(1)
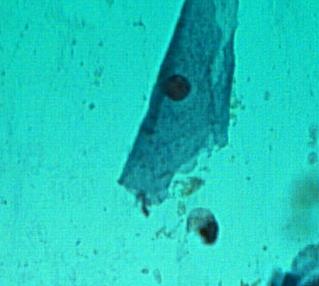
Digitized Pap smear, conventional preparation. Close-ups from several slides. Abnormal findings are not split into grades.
Seen here: normal cells (NILM).
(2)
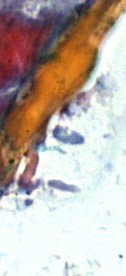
Read as unsuitable for assessment.
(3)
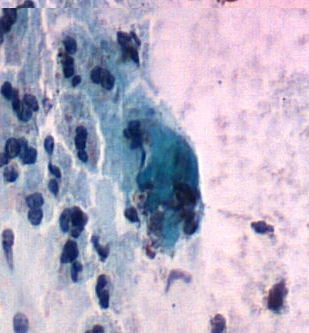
Interpretation: unsuitable for assessment.
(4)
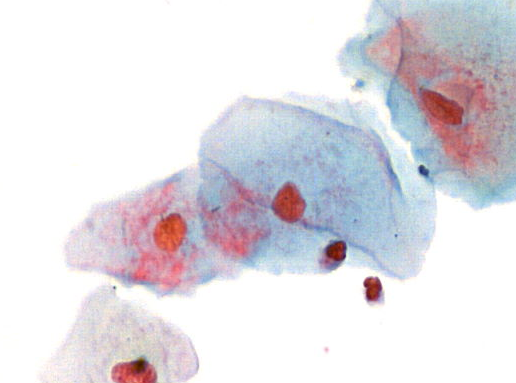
Classified as normal cells (NILM).
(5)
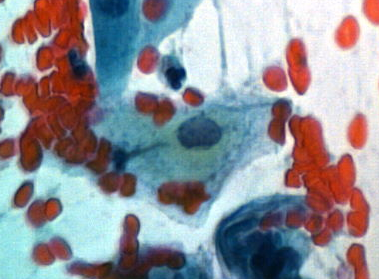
Read as normal cells (NILM).
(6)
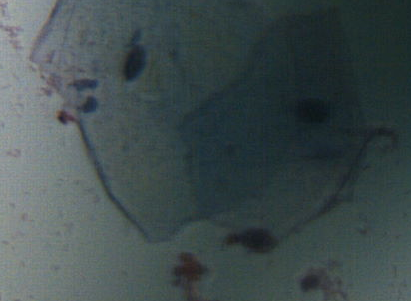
Classified as normal cells (NILM).